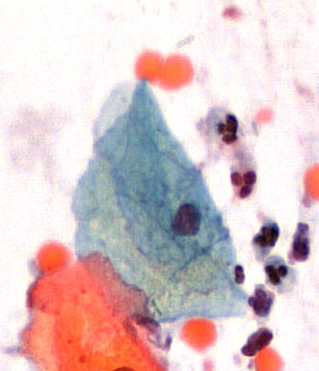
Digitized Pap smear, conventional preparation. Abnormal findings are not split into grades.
No epithelial abnormality (NILM).